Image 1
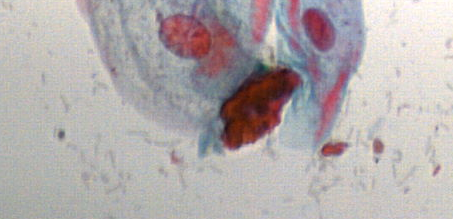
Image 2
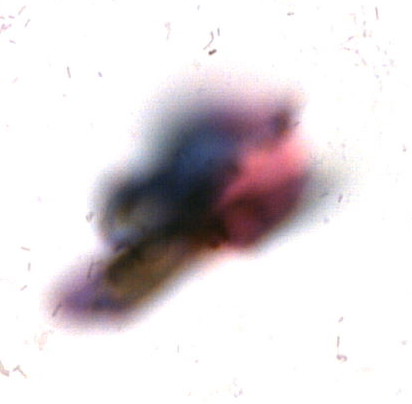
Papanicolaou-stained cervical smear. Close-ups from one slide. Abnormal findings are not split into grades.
Image 1: not suitable for evaluation
Image 2: not suitable for evaluation